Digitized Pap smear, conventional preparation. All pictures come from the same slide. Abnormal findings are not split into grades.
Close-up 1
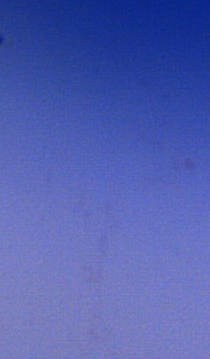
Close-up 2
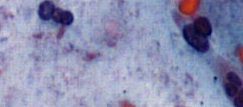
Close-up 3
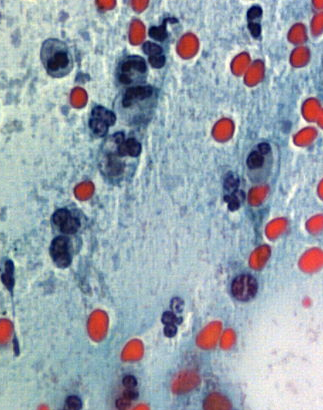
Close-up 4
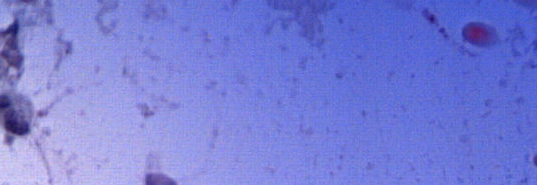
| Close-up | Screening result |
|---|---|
| 1 | not suitable for evaluation |
| 2 | not suitable for evaluation |
| 3 | not suitable for evaluation |
| 4 | not suitable for evaluation |